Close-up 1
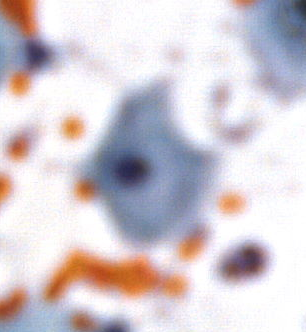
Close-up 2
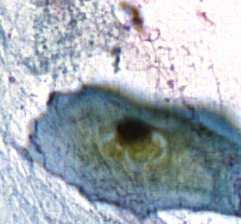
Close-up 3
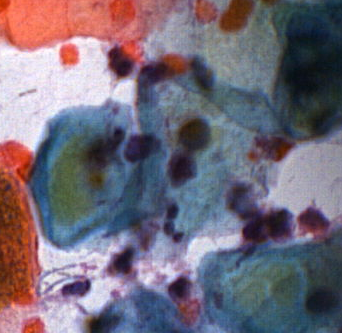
Digitized Pap smear, conventional preparation.
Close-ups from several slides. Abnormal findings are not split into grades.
Close-up 1: unsuitable for assessment
Close-up 2: unsuitable for assessment
Close-up 3: normal, NILM